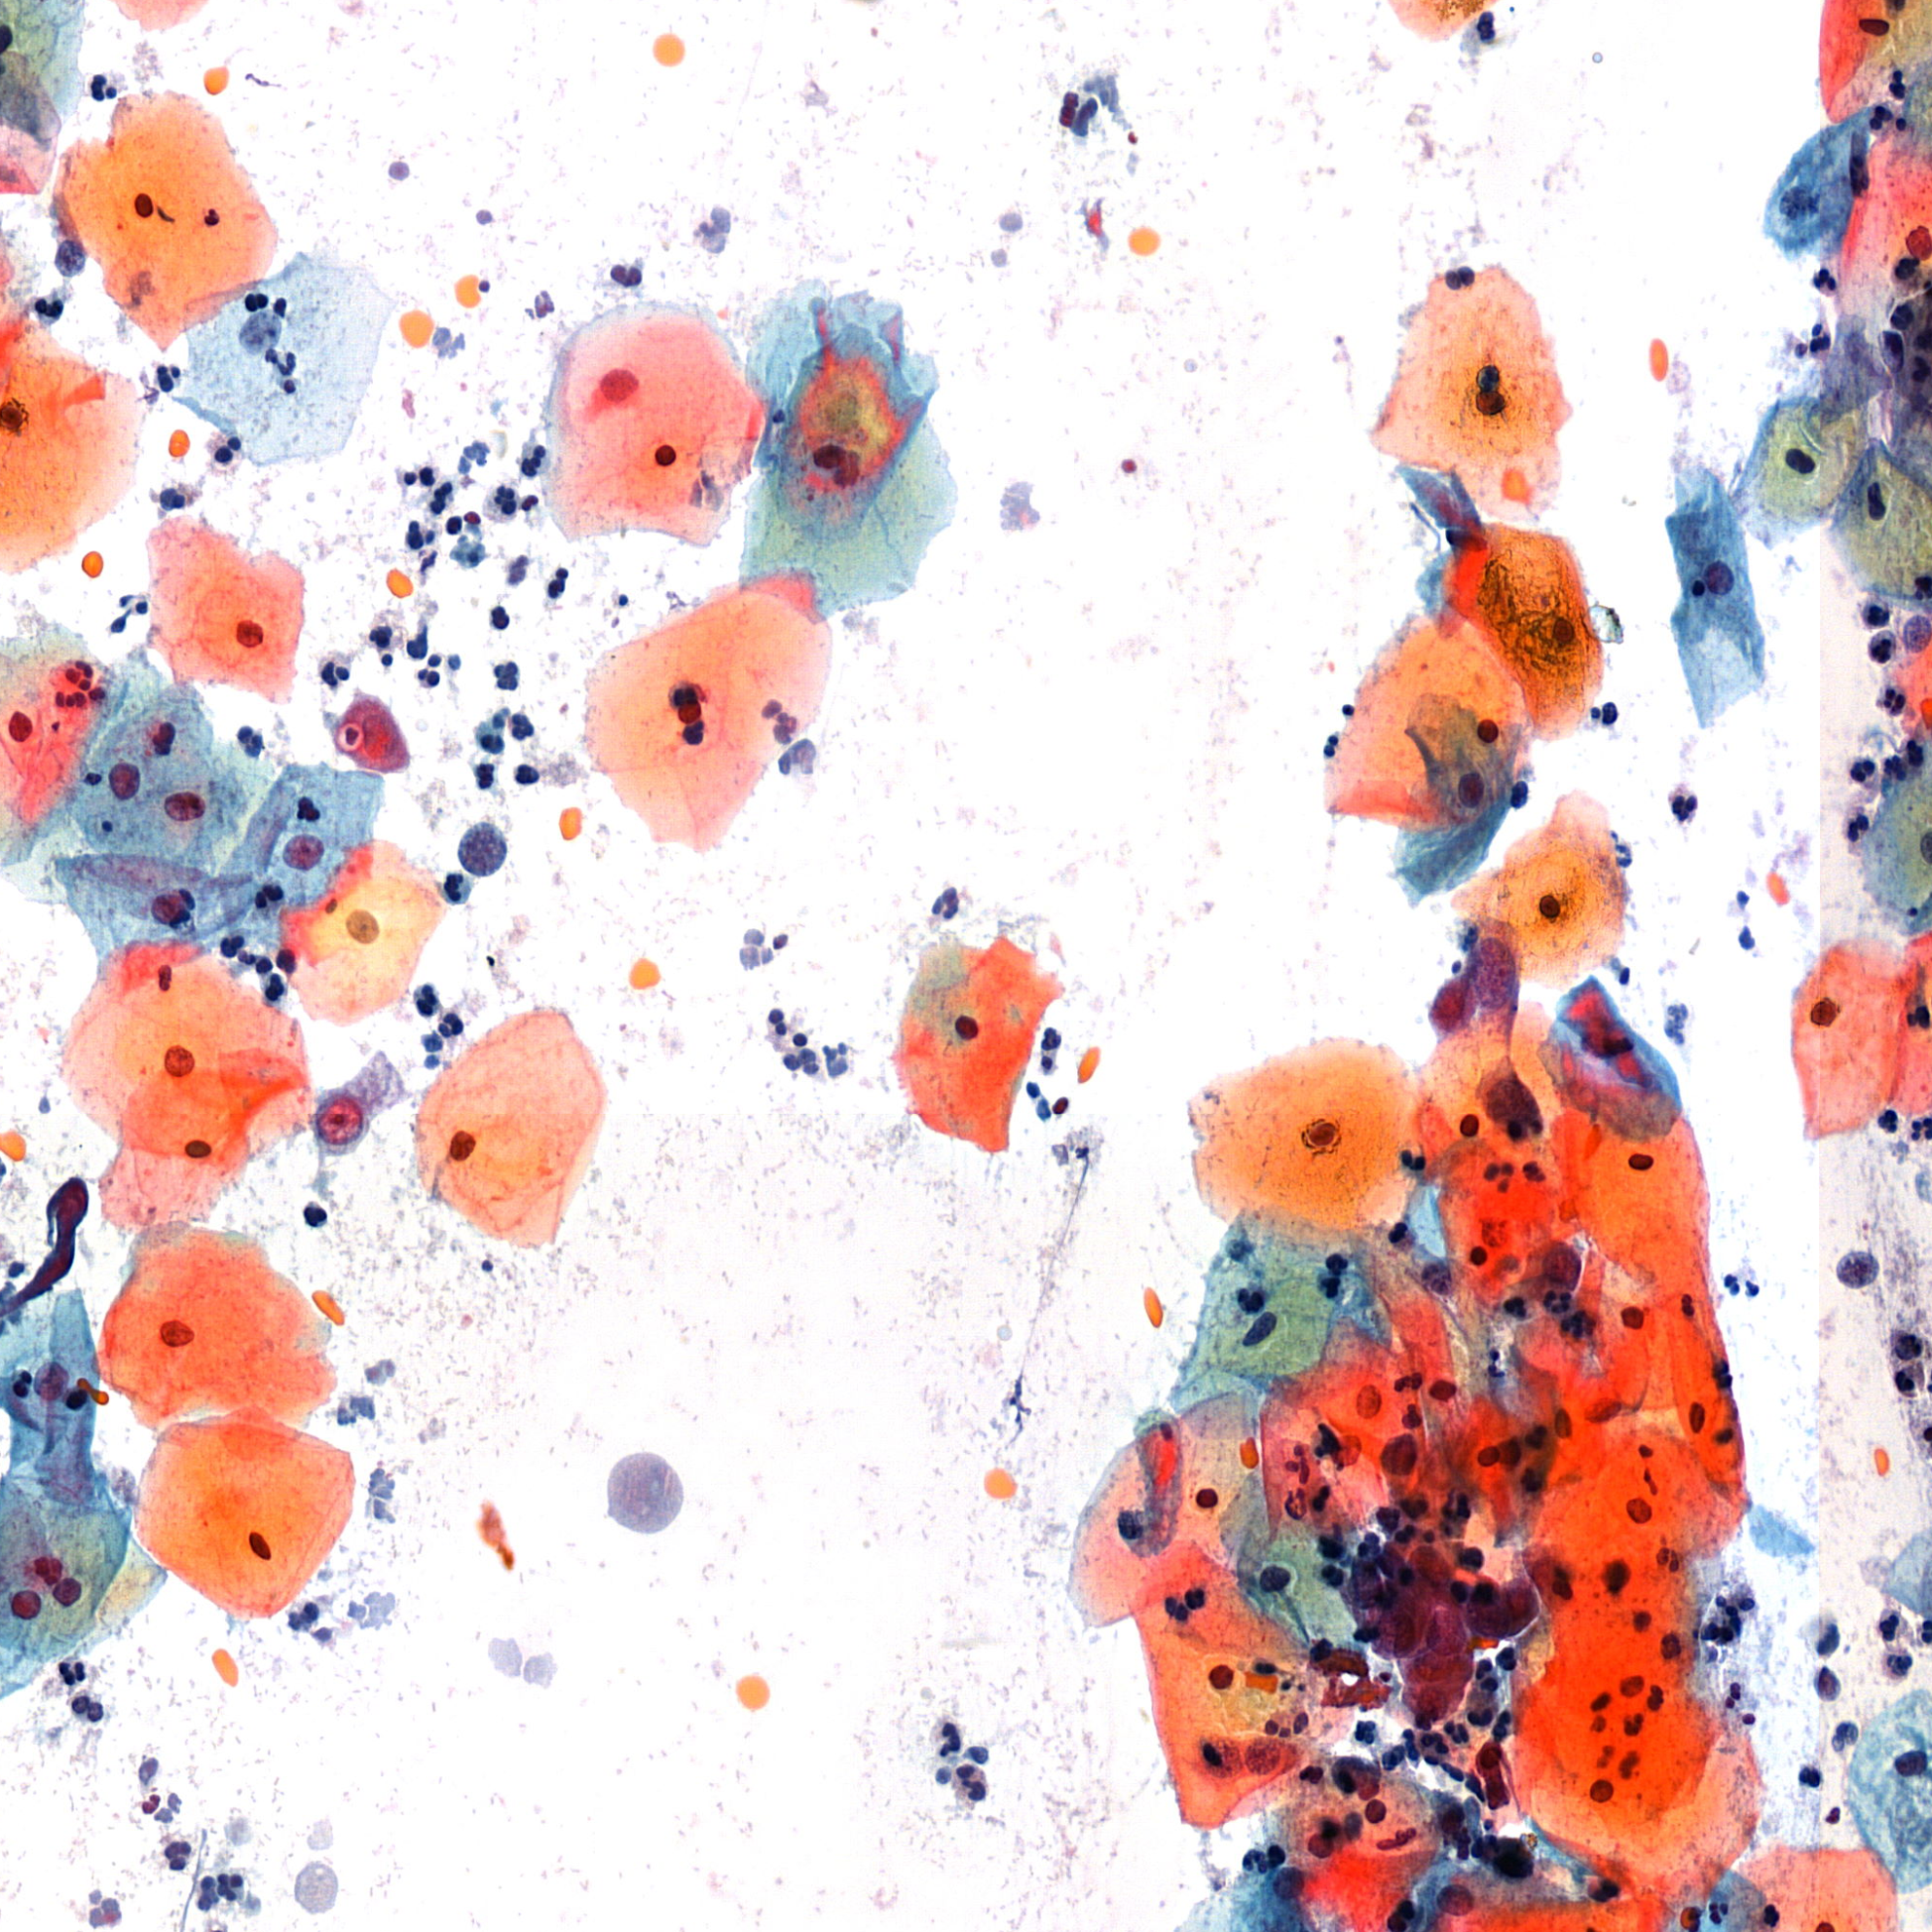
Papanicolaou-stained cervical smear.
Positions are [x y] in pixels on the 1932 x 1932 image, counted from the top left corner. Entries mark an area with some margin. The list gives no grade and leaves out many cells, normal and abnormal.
- [35 63]: normal, NILM
- [1847 169]: normal, NILM
- [284 366]: normal, NILM
- [852 452]: normal, NILM
- [1716 591]: normal, NILM
- [1463 799]: normal, NILM
- [1608 1069]: normal, NILM
- [63 1493]: normal, NILM